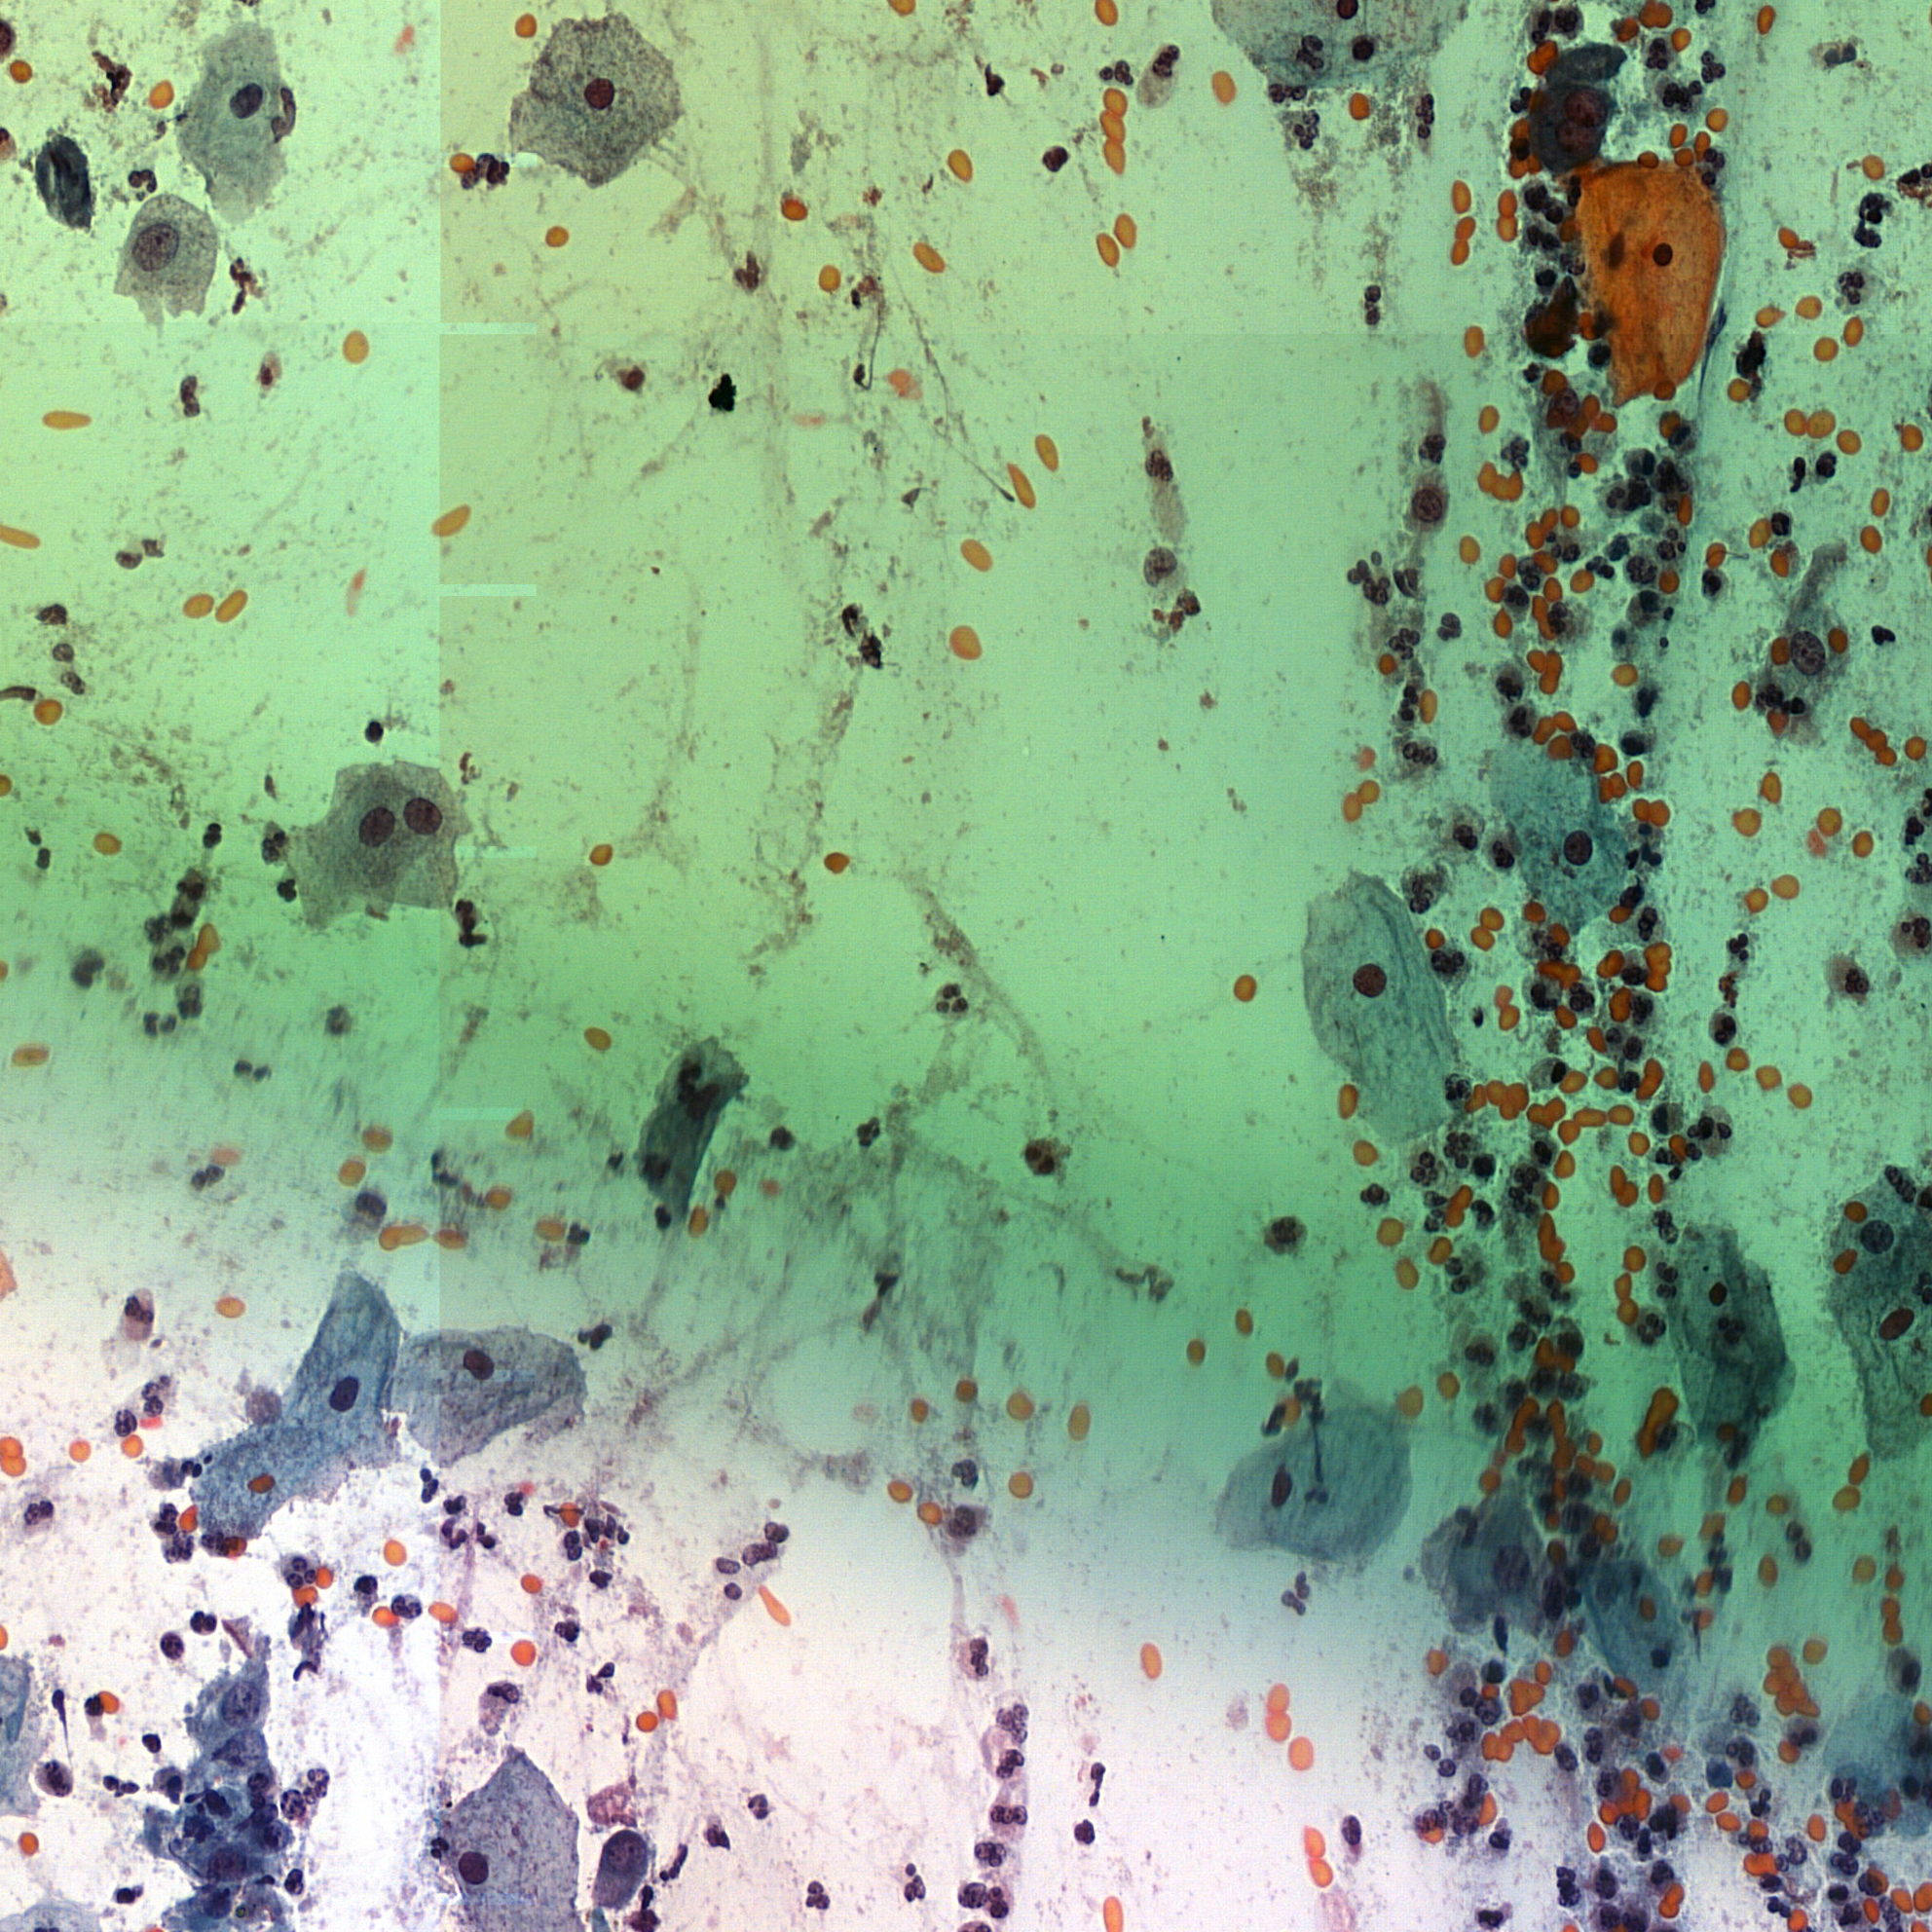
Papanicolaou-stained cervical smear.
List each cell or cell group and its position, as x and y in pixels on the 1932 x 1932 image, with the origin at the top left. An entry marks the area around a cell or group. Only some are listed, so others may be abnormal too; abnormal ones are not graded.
Normal cells (NILM) at x=1646, y=276
Normal cells (NILM) at x=1573, y=840
Normal cells (NILM) at x=1380, y=1004
Normal cells (NILM) at x=1716, y=1329
Normal cells (NILM) at x=1321, y=1483
Not interpretable at x=1492, y=1563
Not interpretable at x=19, y=1733
Not interpretable at x=1874, y=1752